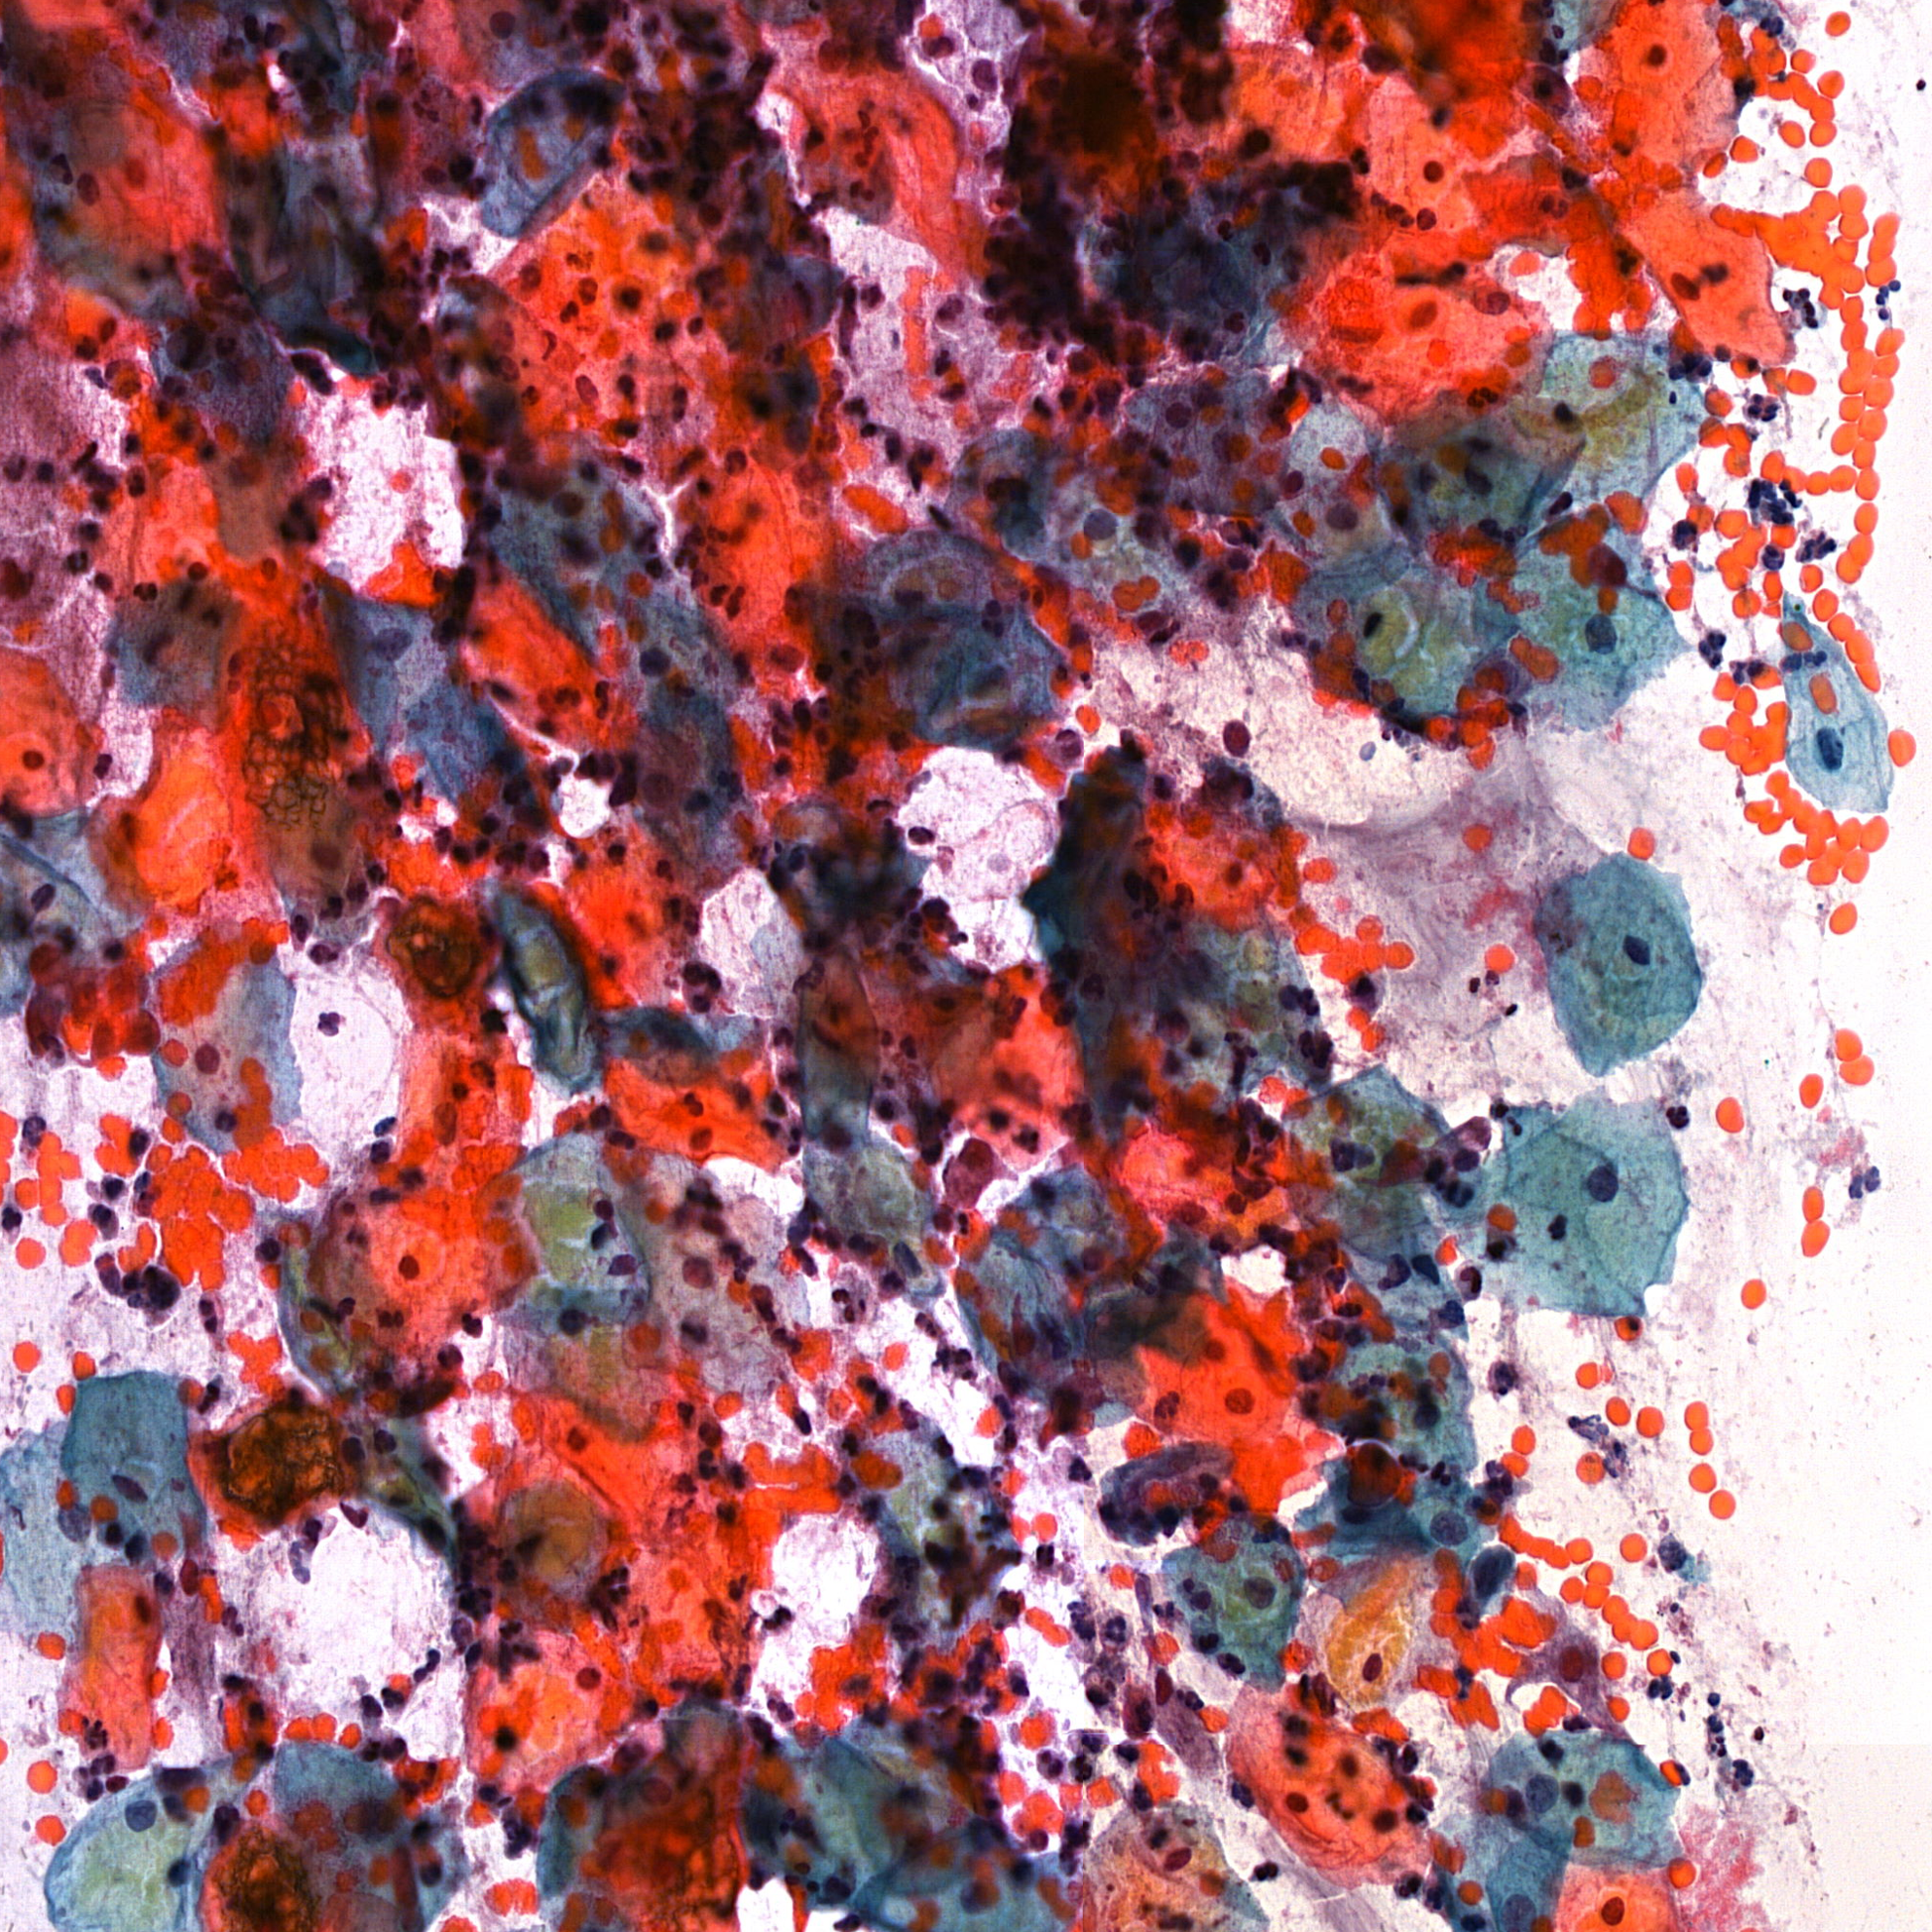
Cervical cytology (conventional smear), Papanicolaou stain.
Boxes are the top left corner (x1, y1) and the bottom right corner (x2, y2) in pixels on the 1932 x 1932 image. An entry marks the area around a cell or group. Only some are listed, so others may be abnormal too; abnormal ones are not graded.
1. Normal, NILM: x1=336, y1=481, x2=737, y2=885
2. Normal, NILM: x1=1413, y1=767, x2=1791, y2=1166
3. Normal, NILM: x1=1401, y1=1010, x2=1775, y2=1413